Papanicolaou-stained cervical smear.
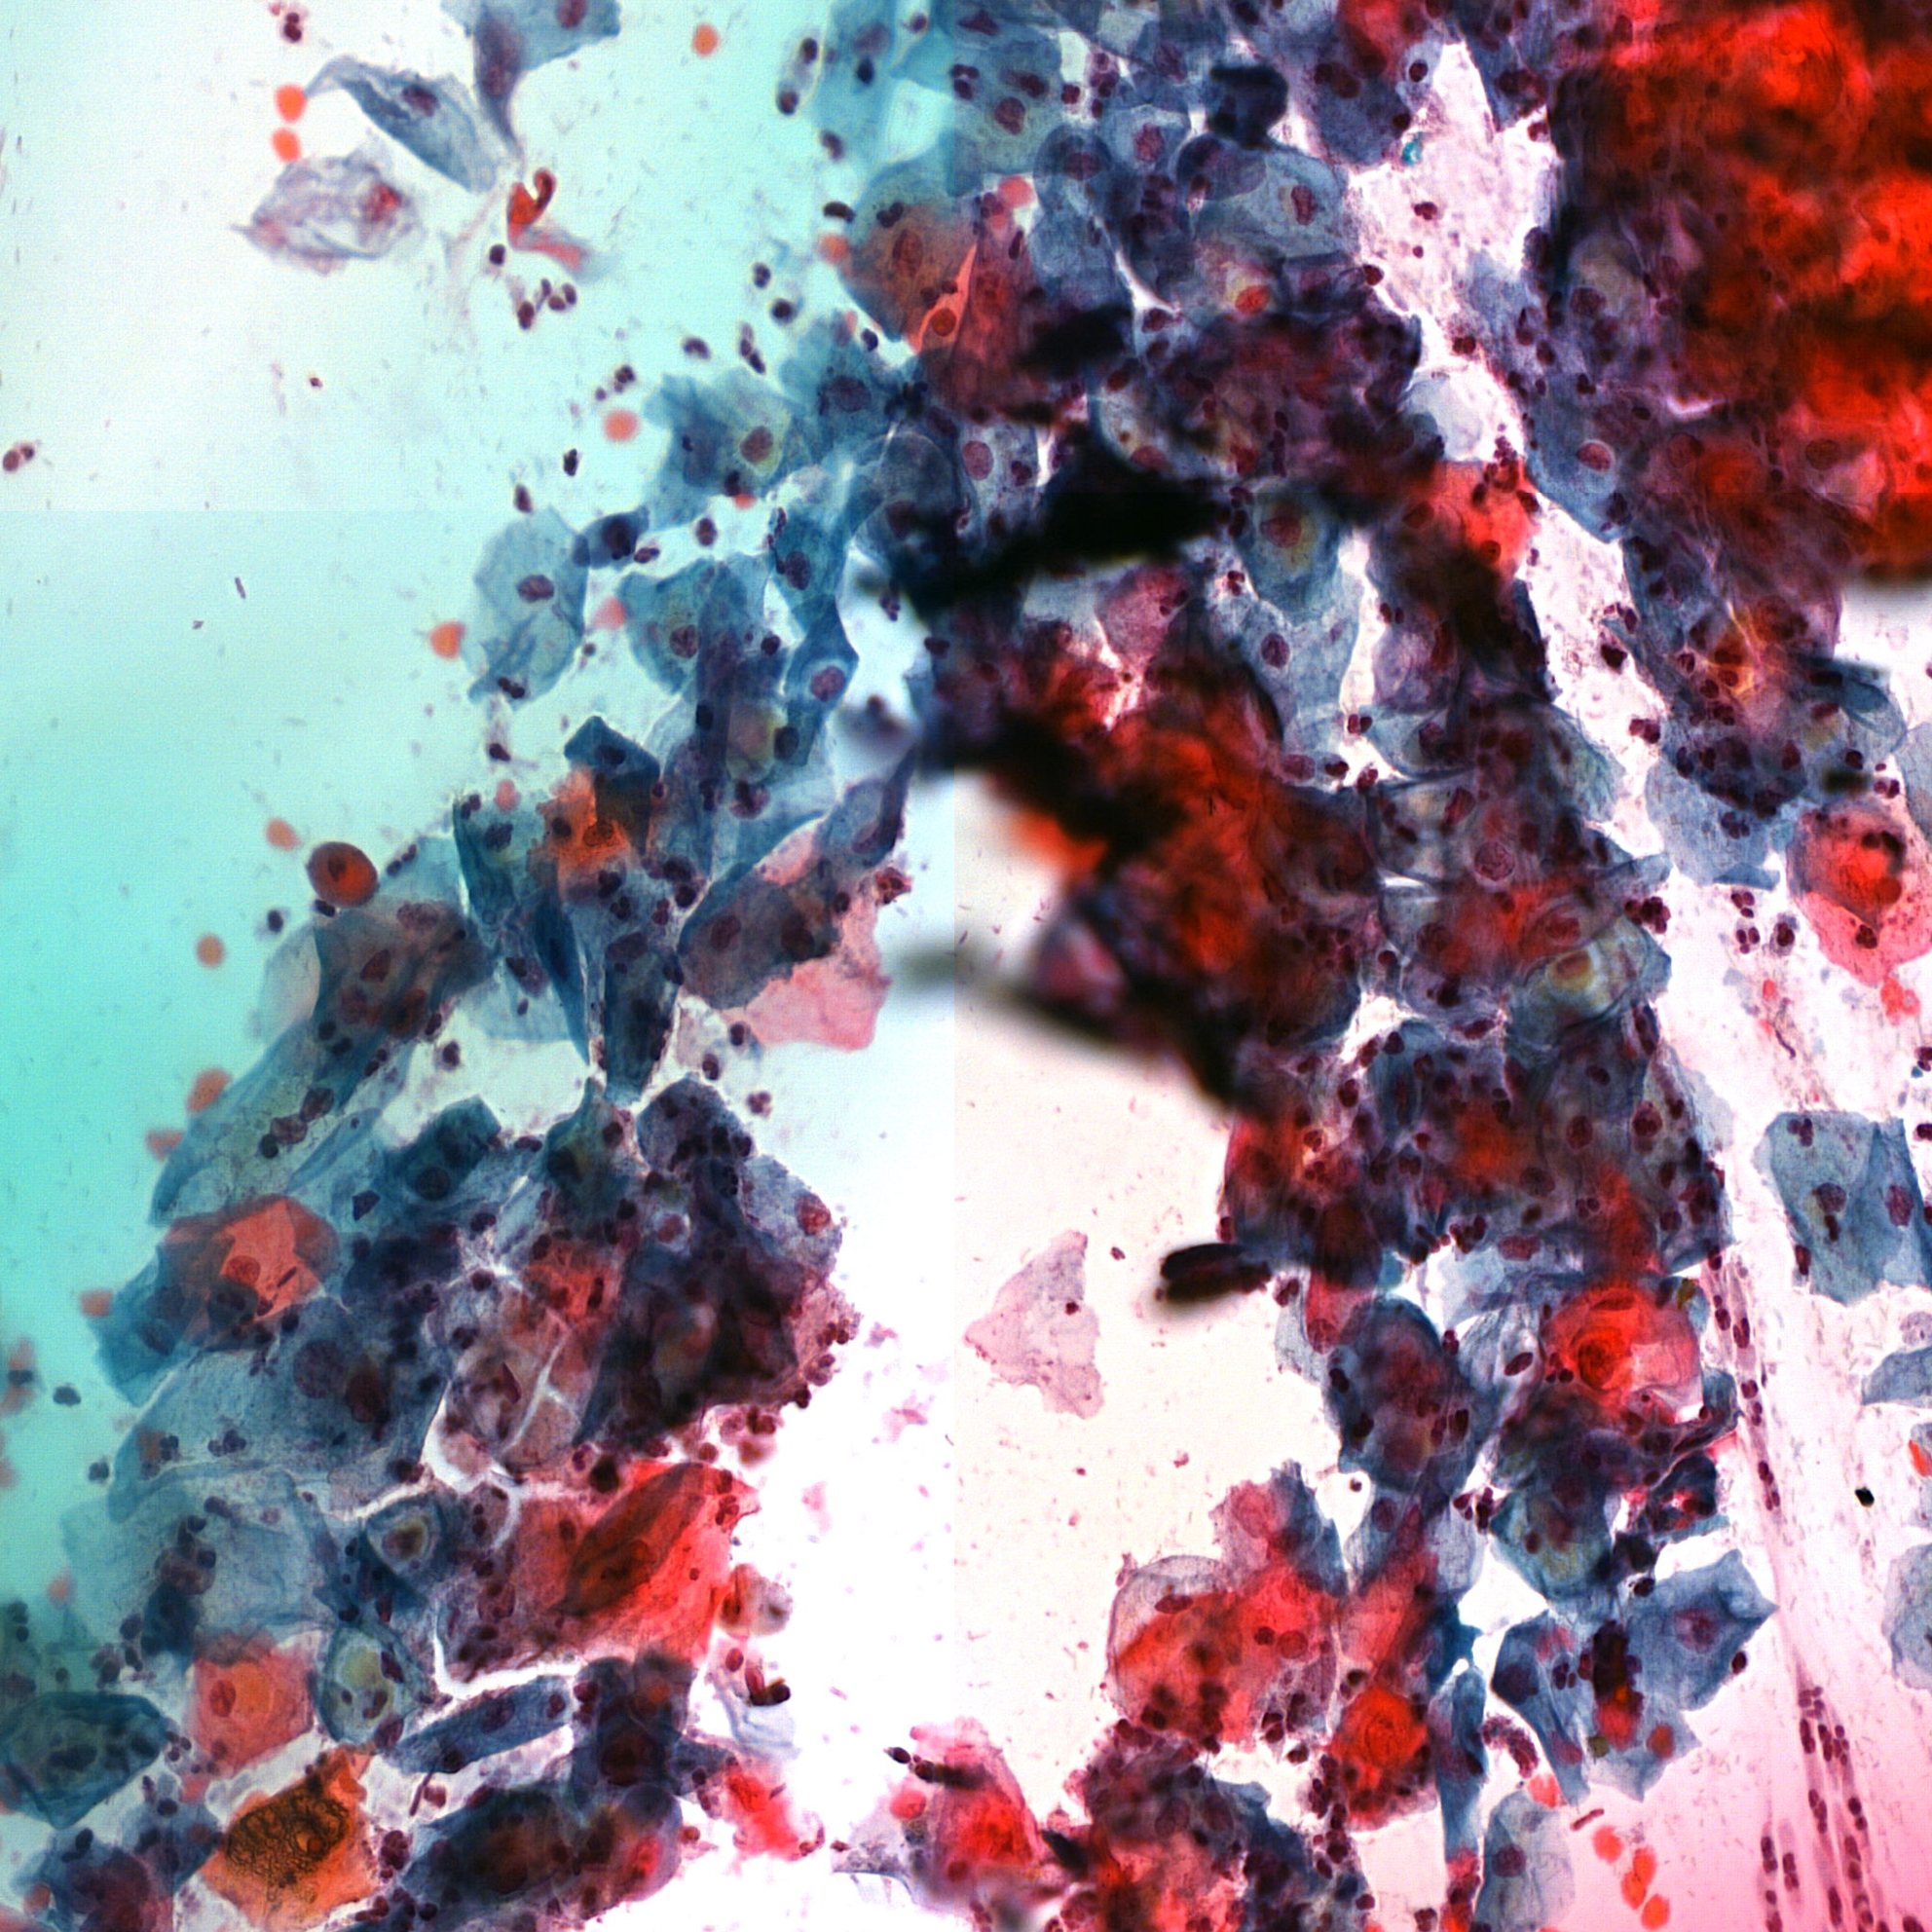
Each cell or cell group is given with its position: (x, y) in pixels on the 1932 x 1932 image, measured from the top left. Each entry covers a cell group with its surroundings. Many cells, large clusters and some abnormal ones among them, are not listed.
Normal cells (NILM) at (768, 451)
Normal cells (NILM) at (529, 605)
Normal cells (NILM) at (689, 631)
Epithelial cell abnormality at (1484, 677)
Normal cells (NILM) at (1838, 1206)
Normal cells (NILM) at (1661, 1656)